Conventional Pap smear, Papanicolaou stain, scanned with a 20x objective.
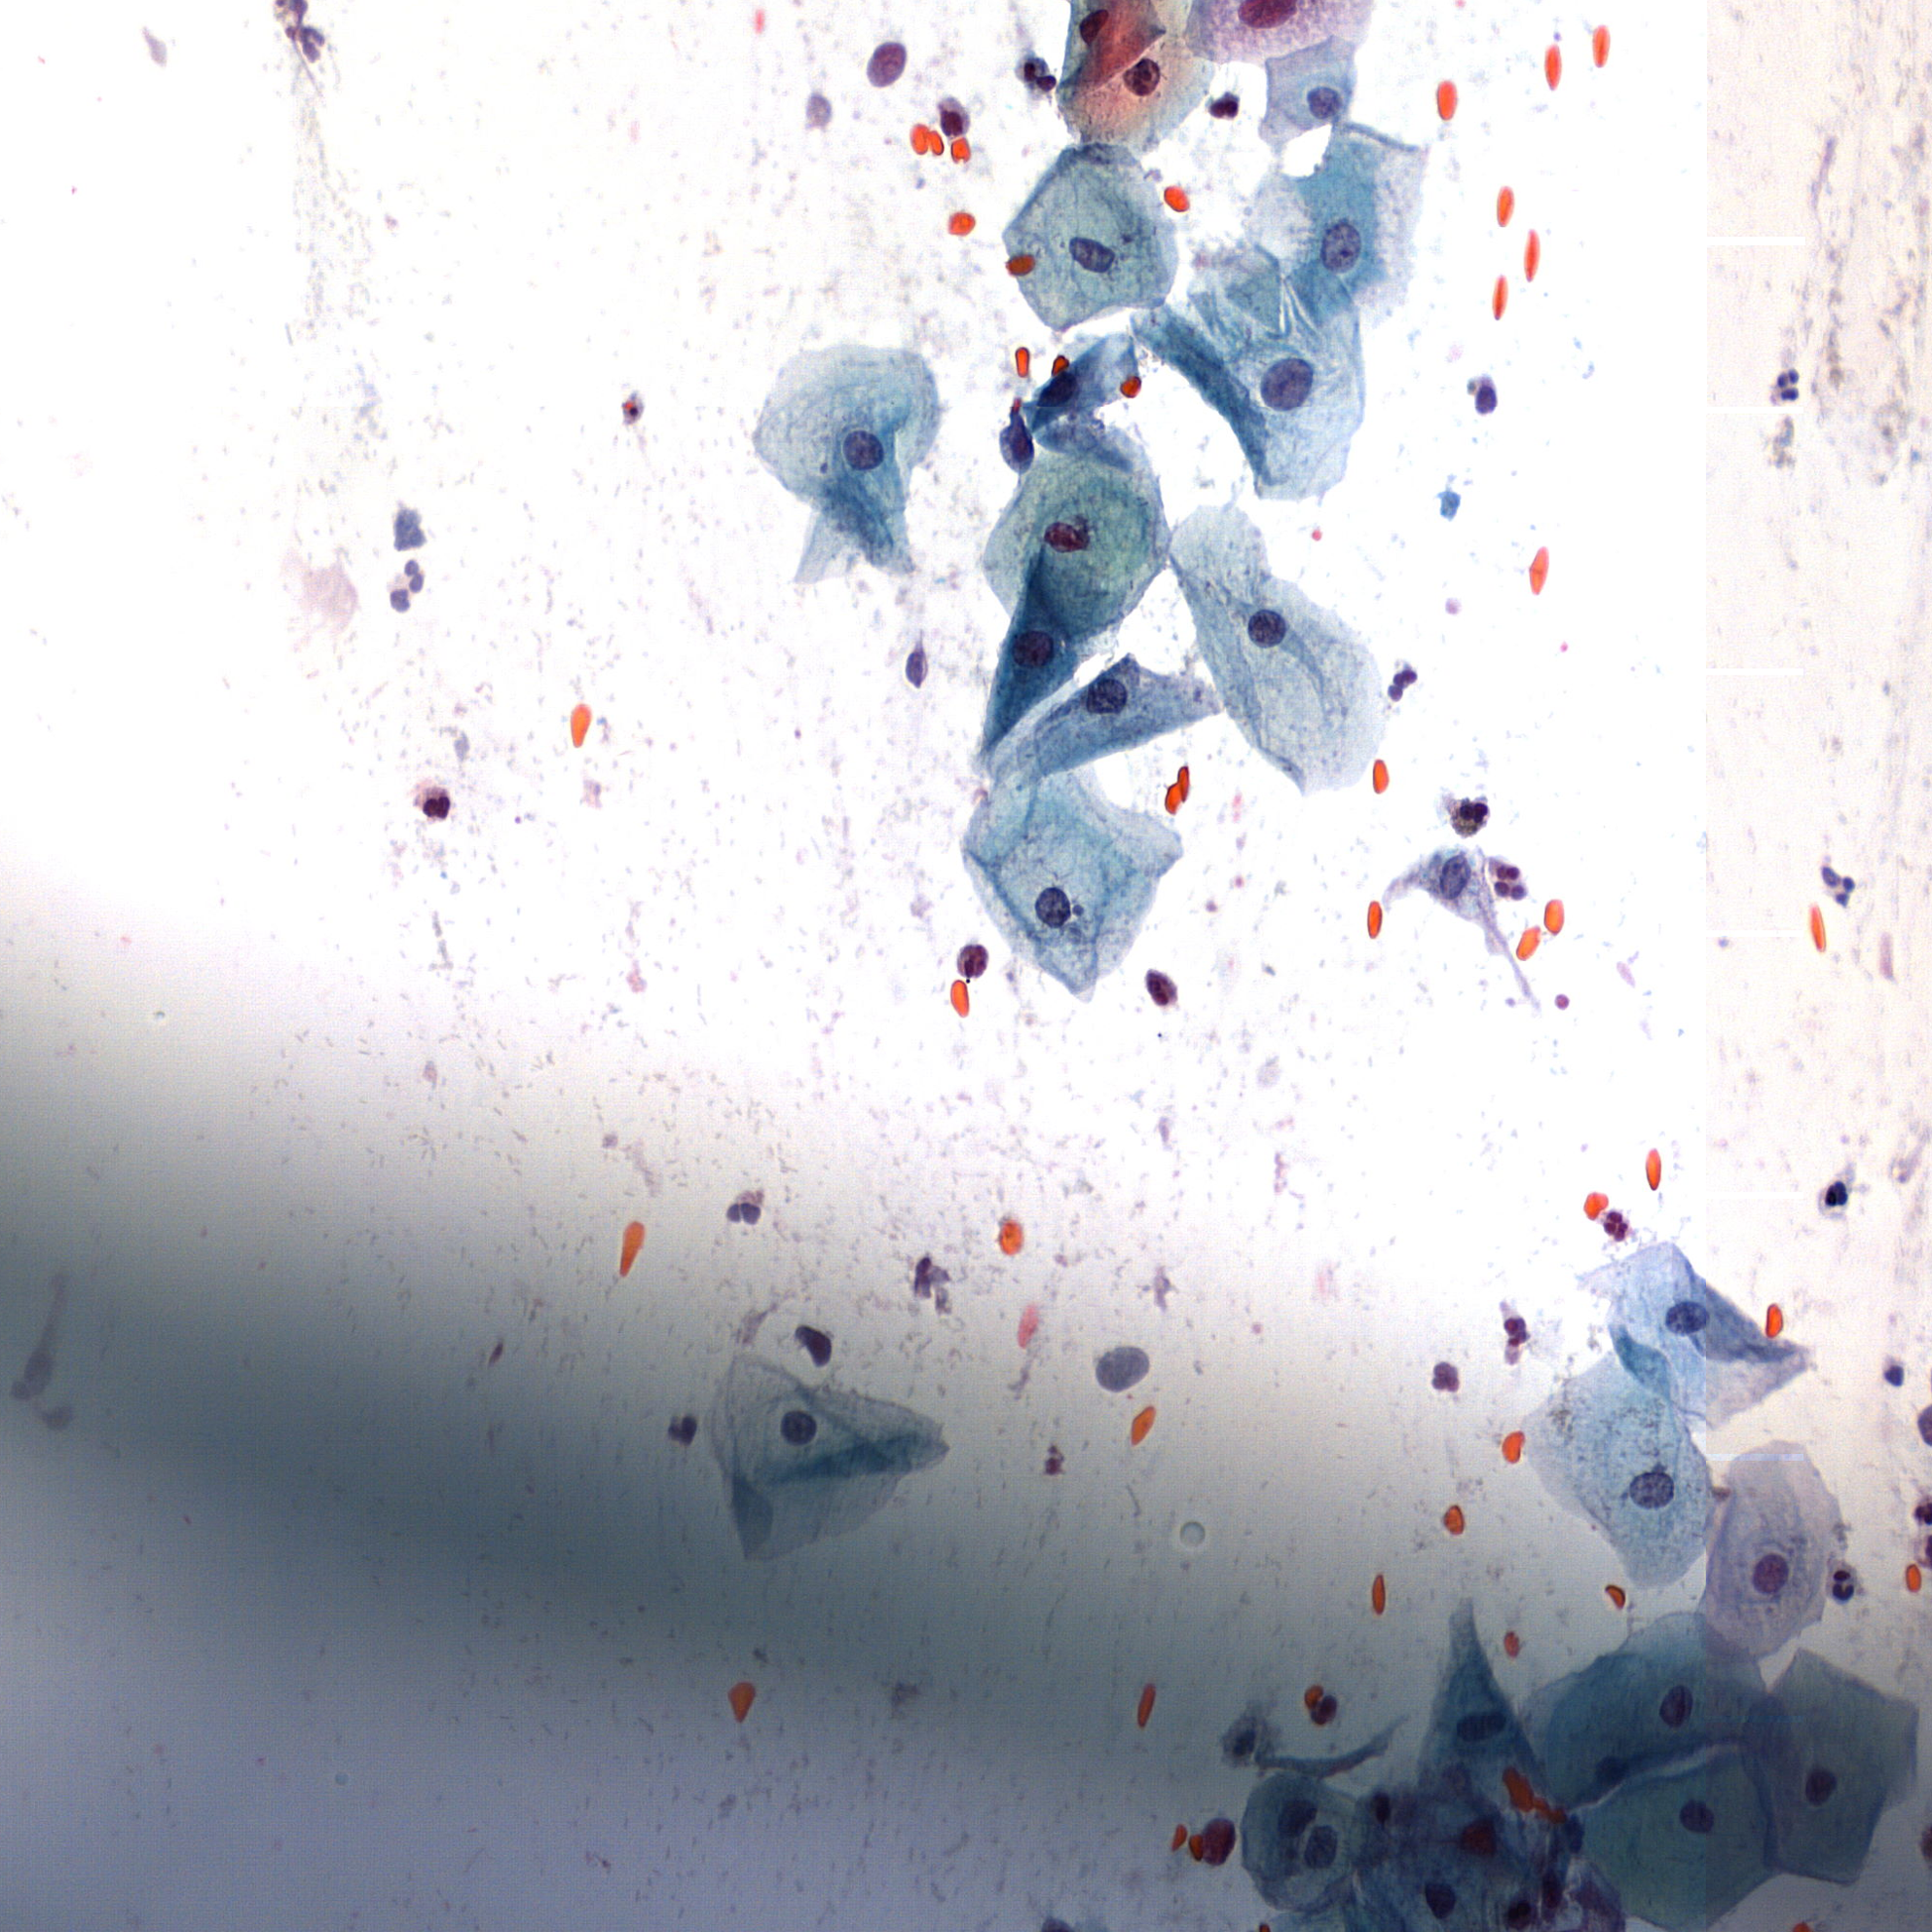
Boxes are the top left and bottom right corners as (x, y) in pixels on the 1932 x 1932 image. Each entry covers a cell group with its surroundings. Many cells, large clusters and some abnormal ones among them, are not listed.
- (1515, 1723), (1923, 1932): no epithelial abnormality (NILM)